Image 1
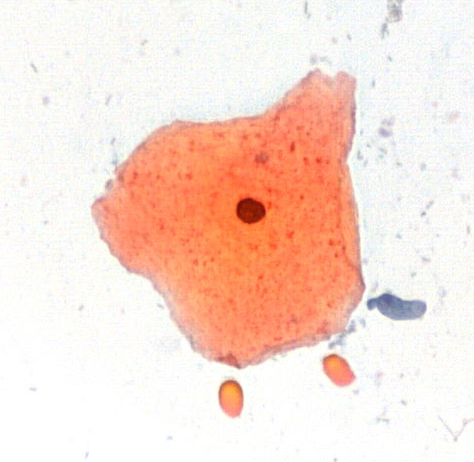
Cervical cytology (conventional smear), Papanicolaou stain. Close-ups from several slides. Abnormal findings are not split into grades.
Interpretation: normal cells (NILM).
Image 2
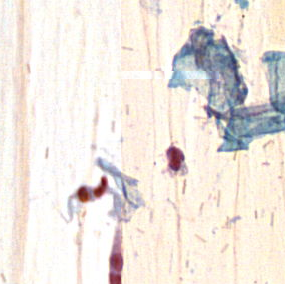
Read as unsuitable for assessment.
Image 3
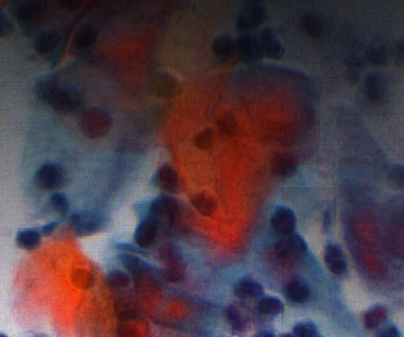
Normal cells (NILM).
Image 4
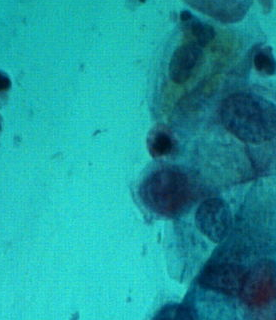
Seen here: epithelial cell abnormality.
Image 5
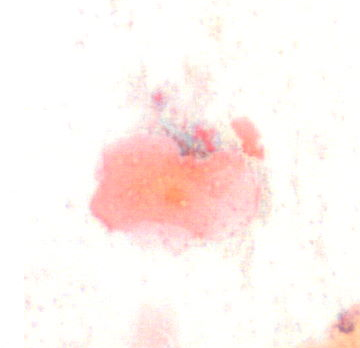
Read as unsuitable for assessment.
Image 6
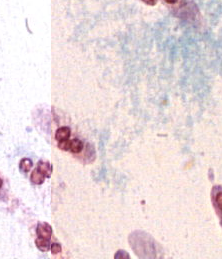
Read as unsuitable for assessment.